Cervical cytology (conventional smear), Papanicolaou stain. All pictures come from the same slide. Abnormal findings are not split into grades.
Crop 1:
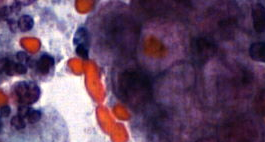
Seen here: not suitable for evaluation.
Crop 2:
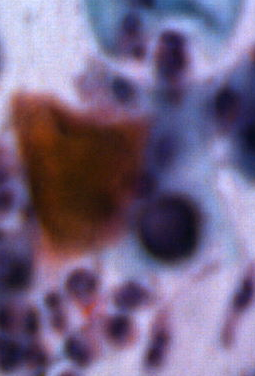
Interpretation: not suitable for evaluation.